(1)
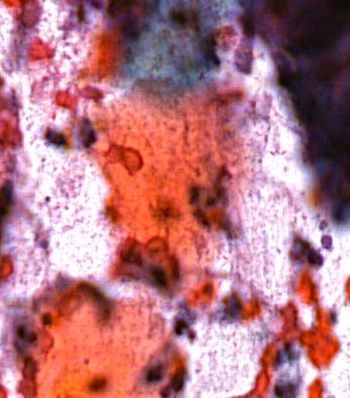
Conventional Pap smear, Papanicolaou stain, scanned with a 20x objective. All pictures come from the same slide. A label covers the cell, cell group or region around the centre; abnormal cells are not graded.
Read as not interpretable.
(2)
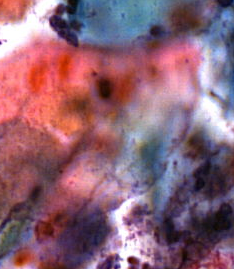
Read as not interpretable.
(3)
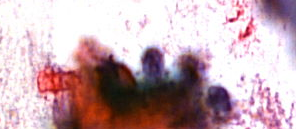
Seen here: not interpretable.